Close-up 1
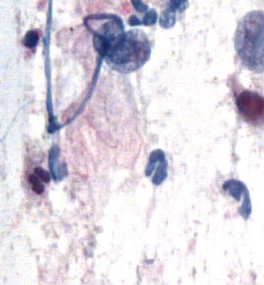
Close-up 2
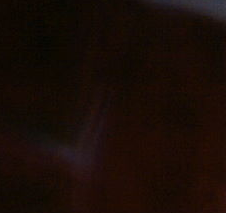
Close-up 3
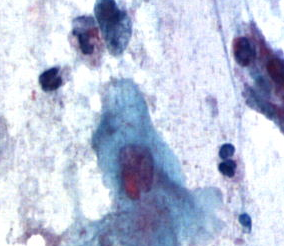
Digitized Pap smear, conventional preparation.
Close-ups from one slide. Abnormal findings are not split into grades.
Close-up 1: unsuitable for assessment
Close-up 2: unsuitable for assessment
Close-up 3: epithelial cell abnormality